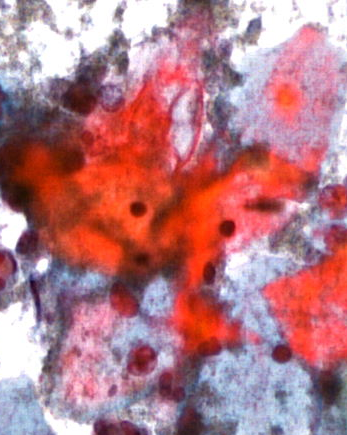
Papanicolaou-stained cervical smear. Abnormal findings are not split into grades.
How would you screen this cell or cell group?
Classified as no epithelial abnormality (NILM).